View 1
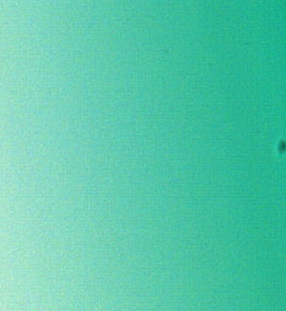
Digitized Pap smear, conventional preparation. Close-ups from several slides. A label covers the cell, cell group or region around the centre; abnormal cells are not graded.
Screening result: not suitable for evaluation
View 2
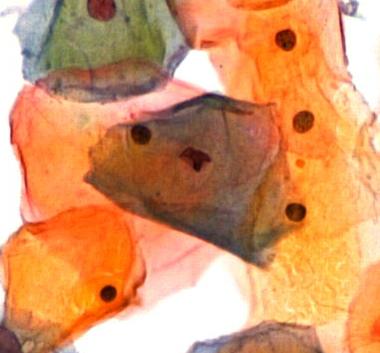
Screening result: no epithelial abnormality (NILM)
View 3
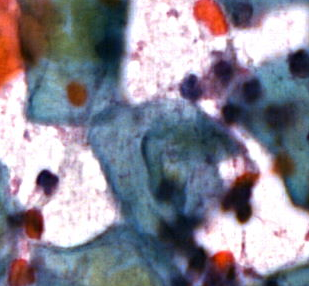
Screening result: no epithelial abnormality (NILM)
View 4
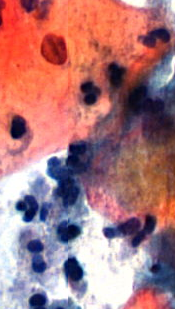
Screening result: no epithelial abnormality (NILM)
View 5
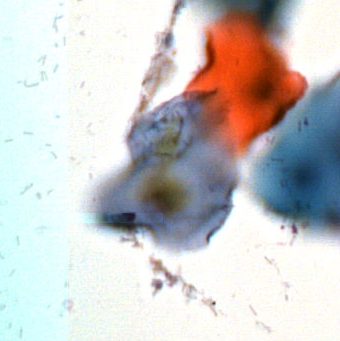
Screening result: not suitable for evaluation
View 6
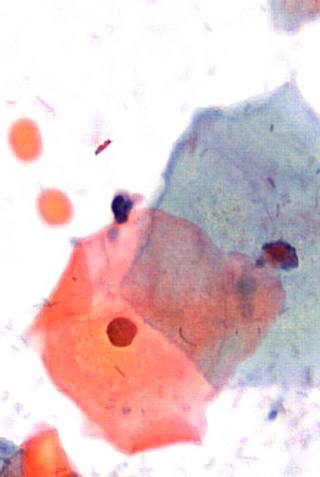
Screening result: no epithelial abnormality (NILM)